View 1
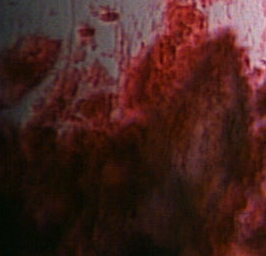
Cervical cytology (conventional smear), Papanicolaou stain.
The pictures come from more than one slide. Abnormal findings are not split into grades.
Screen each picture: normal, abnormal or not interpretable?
Interpretation: not interpretable.
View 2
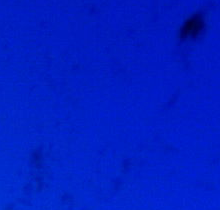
Classified as not interpretable.
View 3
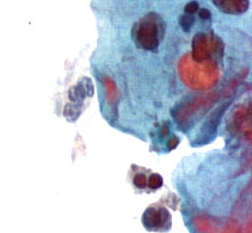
Read as normal, NILM.
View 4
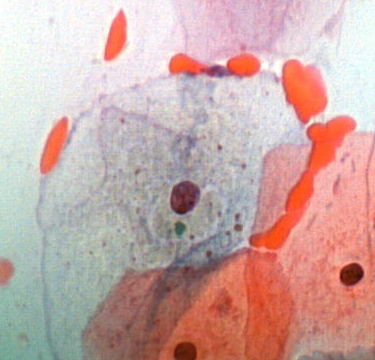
Seen here: normal, NILM.